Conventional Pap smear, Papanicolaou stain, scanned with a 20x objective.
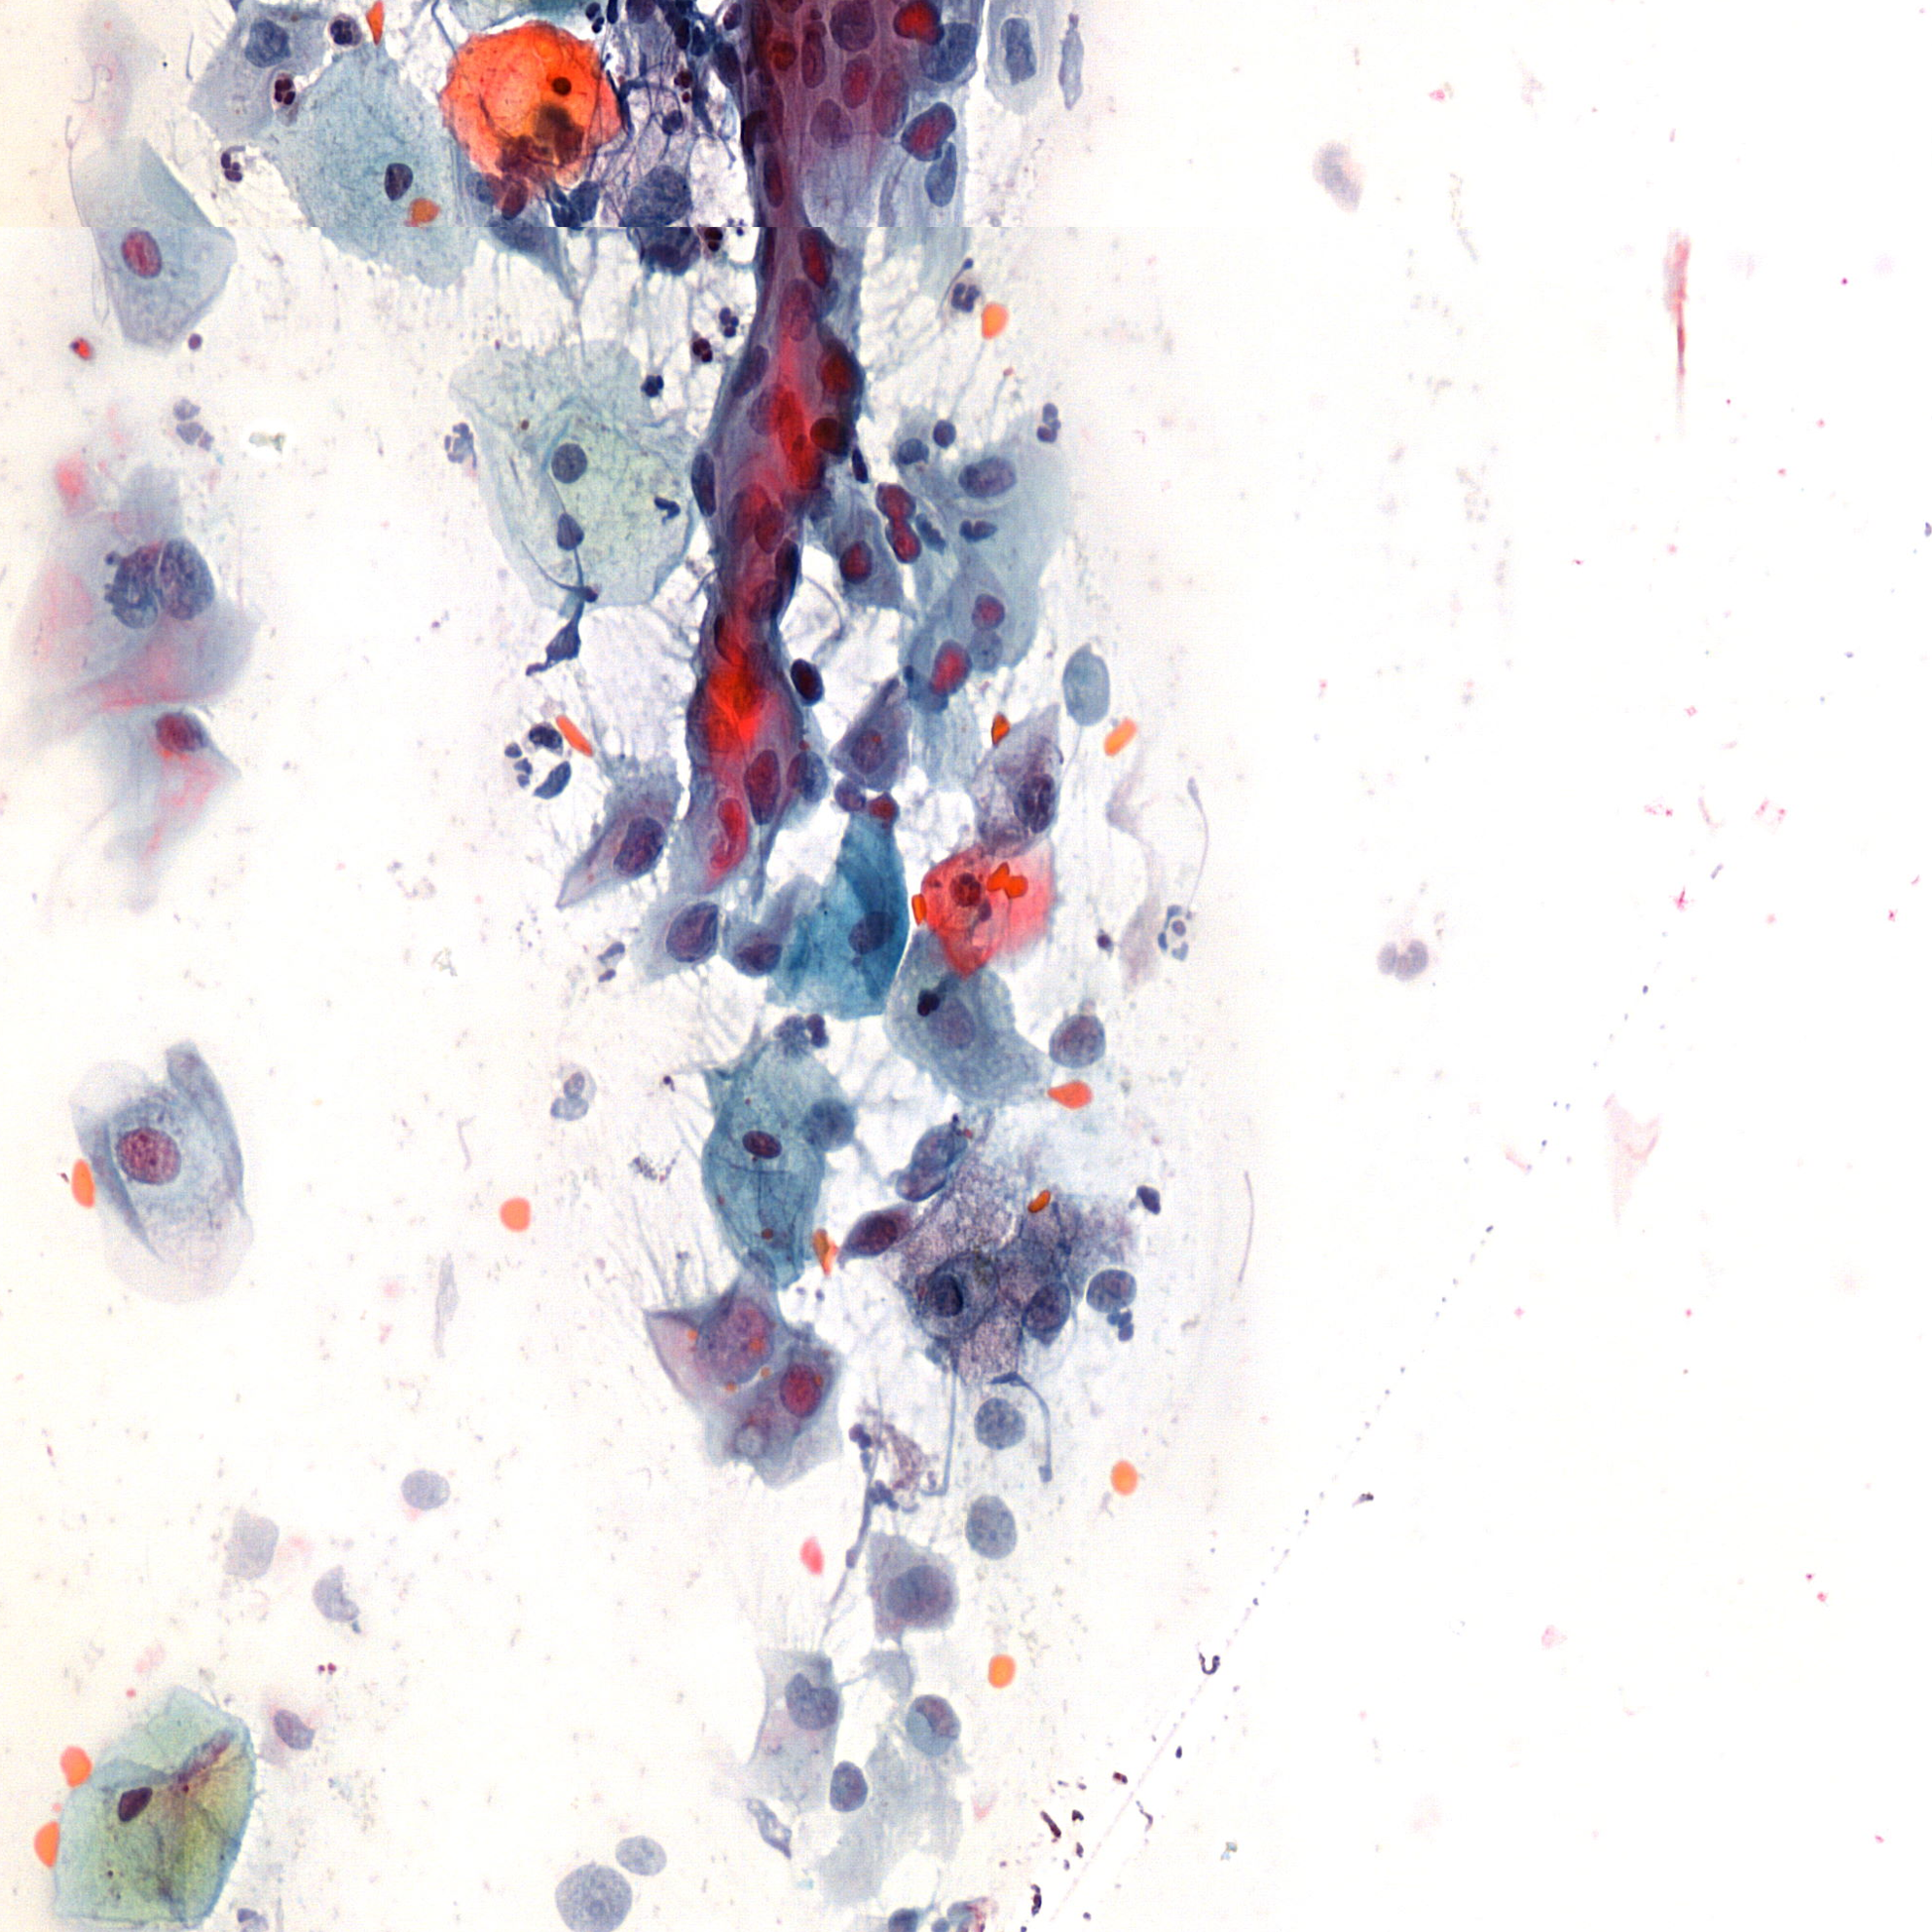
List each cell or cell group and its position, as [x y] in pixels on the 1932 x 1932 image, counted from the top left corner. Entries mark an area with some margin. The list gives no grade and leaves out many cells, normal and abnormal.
1. Normal cells (NILM): [532 147]
2. Normal cells (NILM): [153 250]
3. Abnormal epithelial cells: [838 275]
4. Abnormal epithelial cells: [66 603]
5. Abnormal epithelial cells: [708 720]
6. Normal cells (NILM): [777 1163]
7. Normal cells (NILM): [988 1300]